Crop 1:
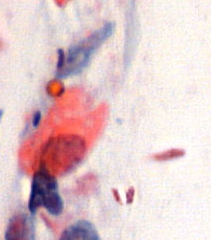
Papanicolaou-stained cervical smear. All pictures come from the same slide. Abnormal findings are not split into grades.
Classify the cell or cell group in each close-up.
Seen here: epithelial cell abnormality.
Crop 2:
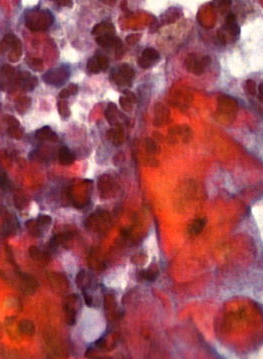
Seen here: not suitable for evaluation.